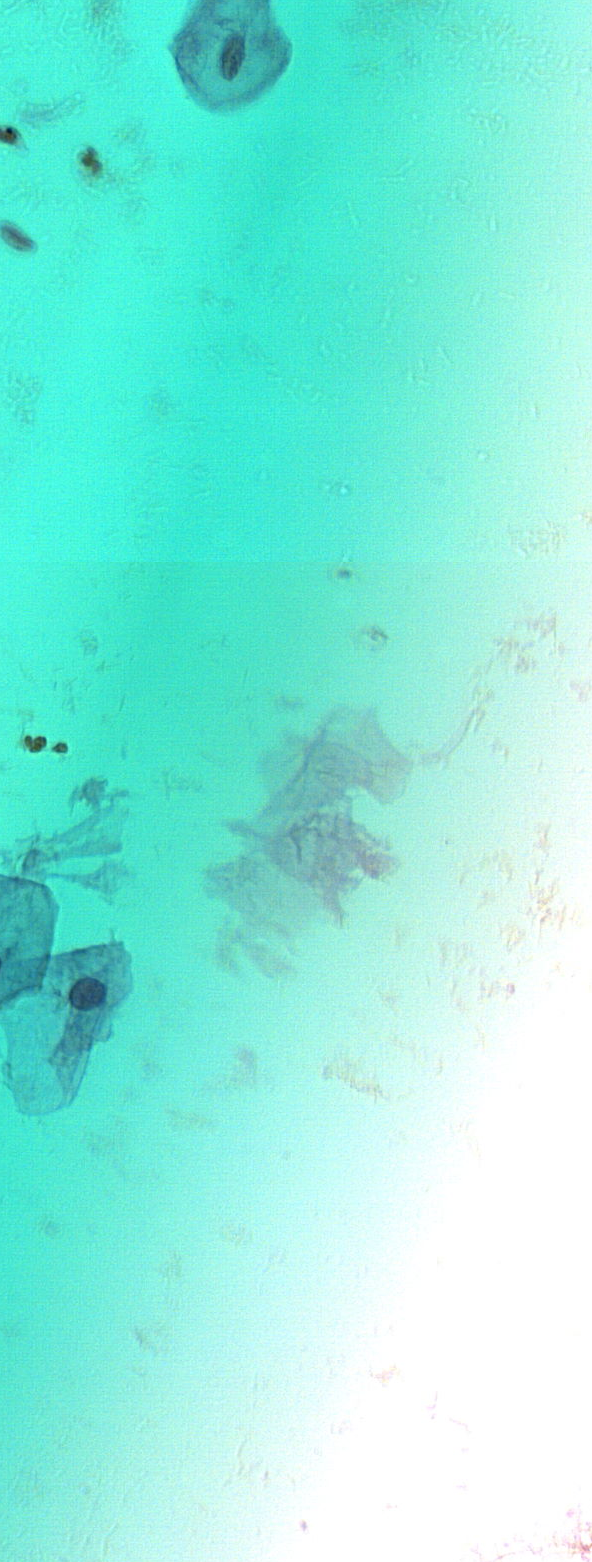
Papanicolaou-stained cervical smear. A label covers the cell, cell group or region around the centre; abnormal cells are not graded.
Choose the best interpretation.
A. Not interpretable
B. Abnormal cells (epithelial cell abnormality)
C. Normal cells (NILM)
C. Normal cells (NILM)